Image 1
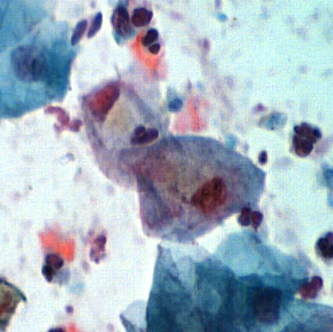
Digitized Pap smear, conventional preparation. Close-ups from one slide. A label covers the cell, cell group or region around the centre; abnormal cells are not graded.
Seen here: no epithelial abnormality (NILM).
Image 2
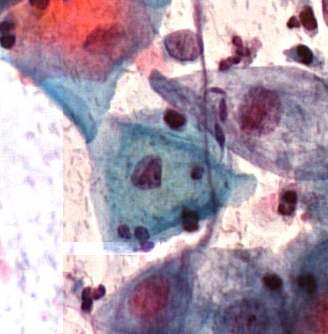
Seen here: no epithelial abnormality (NILM).
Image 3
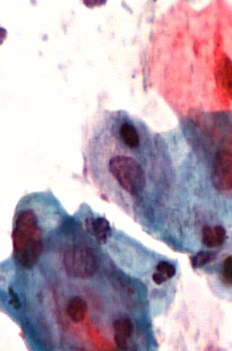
Classified as abnormal cells (epithelial cell abnormality).
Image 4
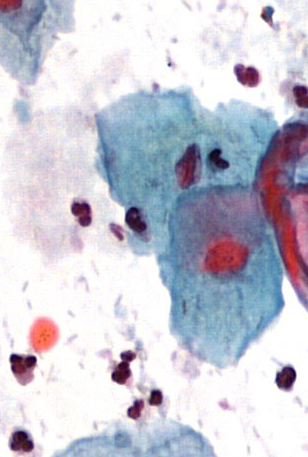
Read as no epithelial abnormality (NILM).
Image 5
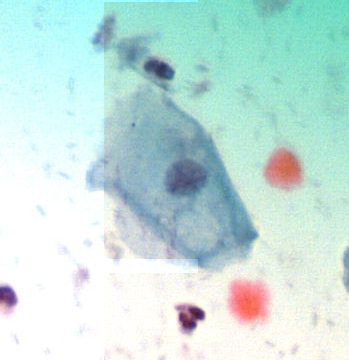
Read as no epithelial abnormality (NILM).
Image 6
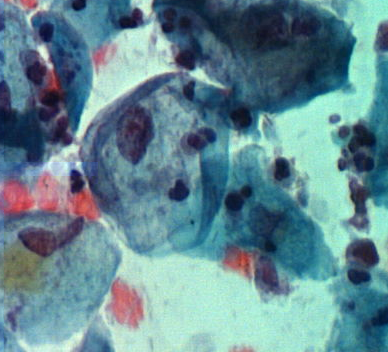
Abnormal cells (epithelial cell abnormality).